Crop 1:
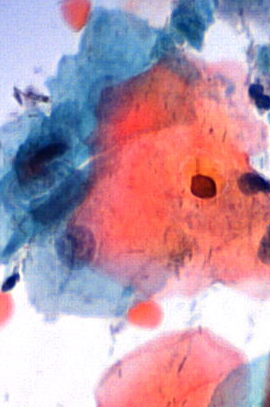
Digitized Pap smear, conventional preparation.
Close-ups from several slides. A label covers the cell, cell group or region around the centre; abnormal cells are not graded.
Classified as normal, NILM.
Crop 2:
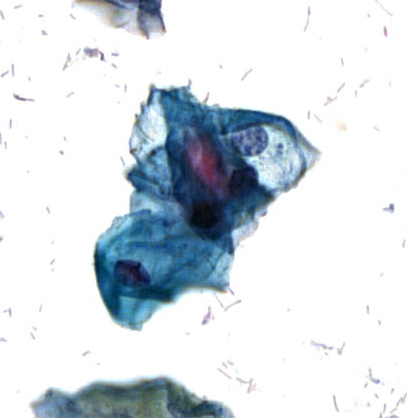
Epithelial cell abnormality.
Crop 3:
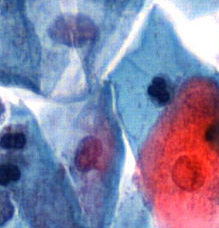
Seen here: normal, NILM.
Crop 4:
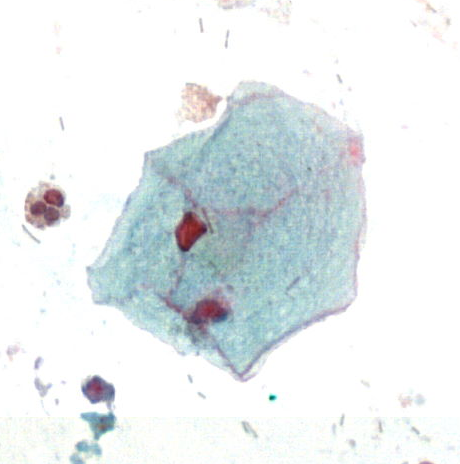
Seen here: normal, NILM.
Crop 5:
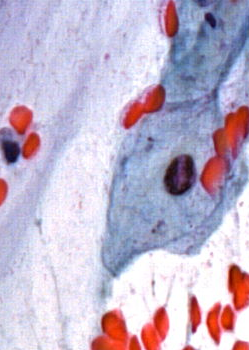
Read as epithelial cell abnormality.